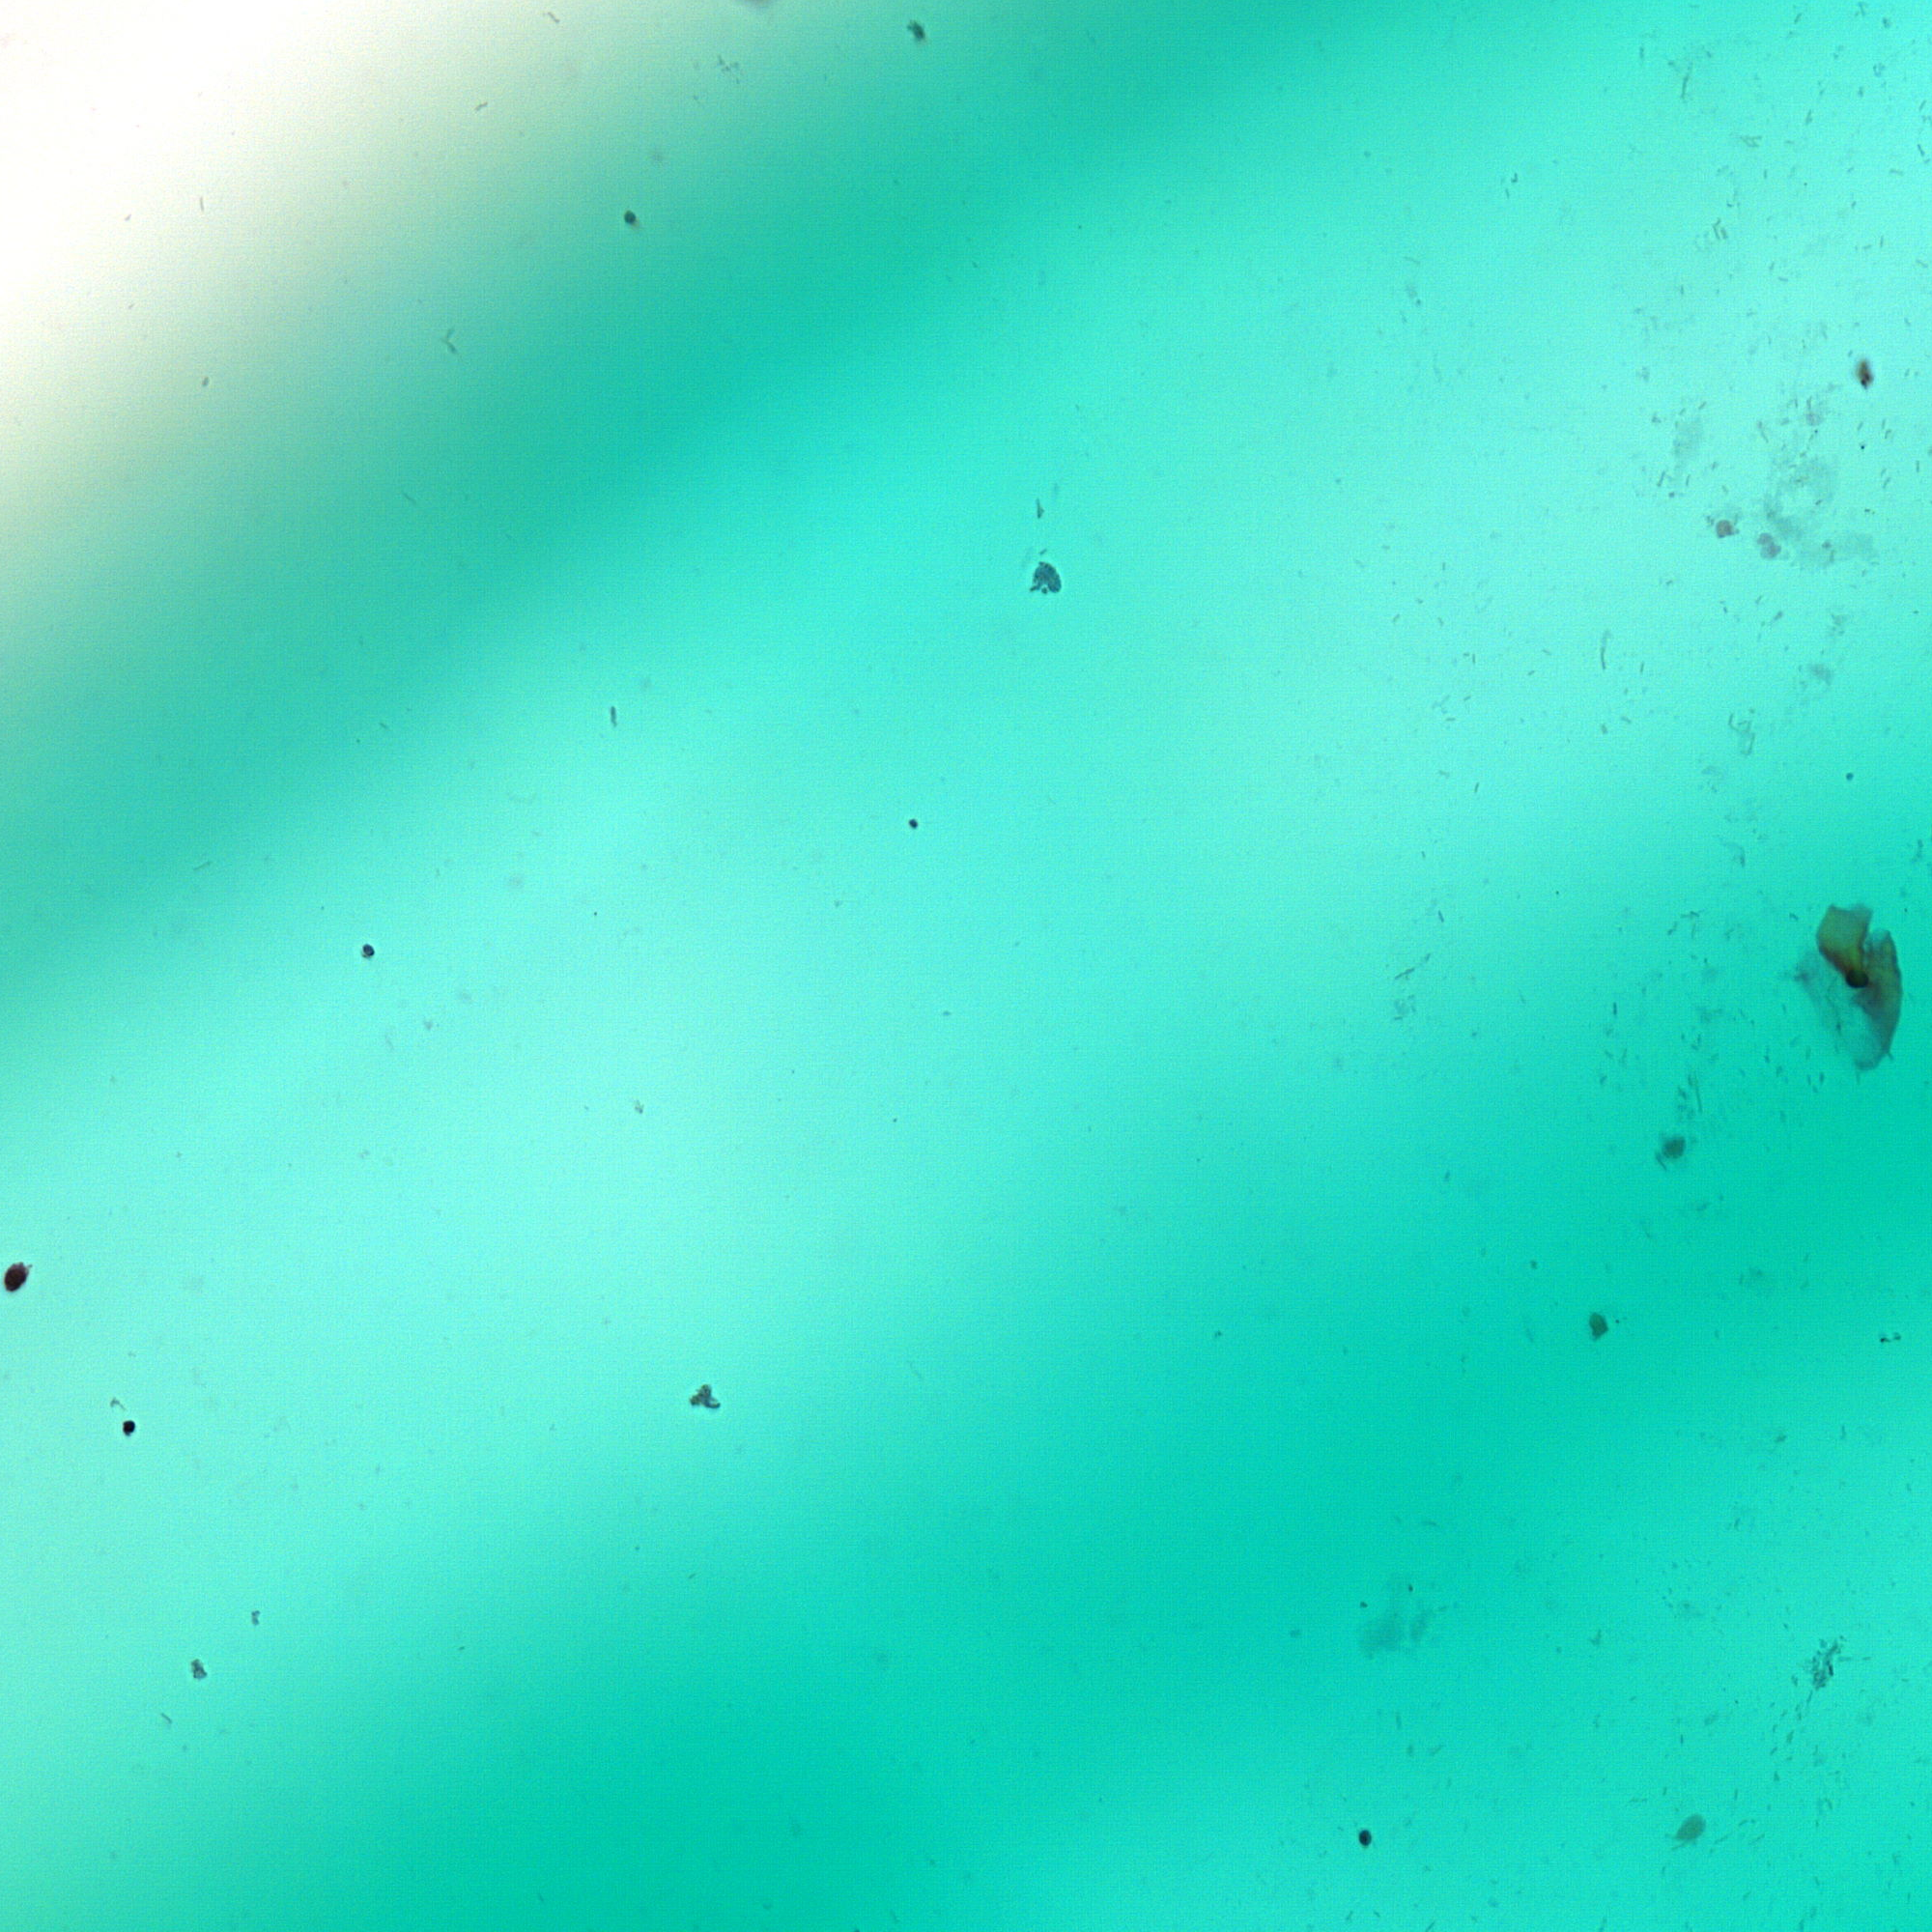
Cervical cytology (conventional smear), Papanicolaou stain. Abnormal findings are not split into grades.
Screening result: not suitable for evaluation